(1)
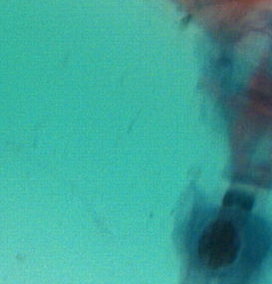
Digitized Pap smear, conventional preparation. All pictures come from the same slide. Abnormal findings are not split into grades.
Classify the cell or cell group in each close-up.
Seen here: not interpretable.
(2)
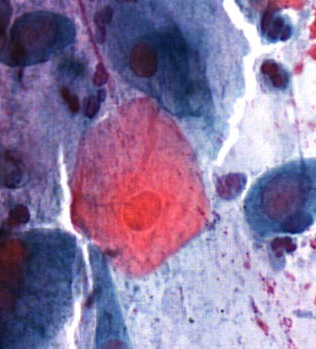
Interpretation: no epithelial abnormality (NILM).
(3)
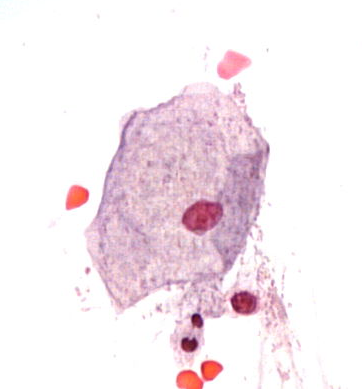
Read as no epithelial abnormality (NILM).
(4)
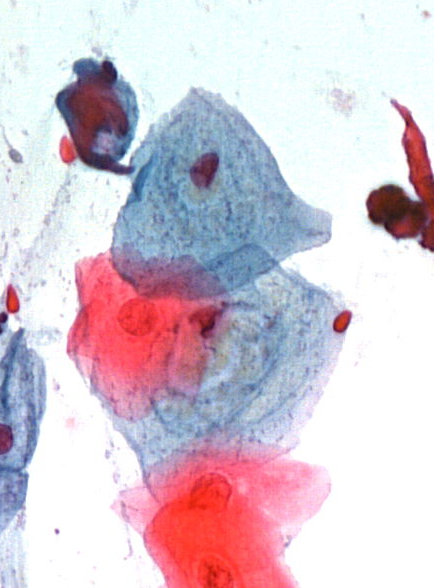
Read as no epithelial abnormality (NILM).
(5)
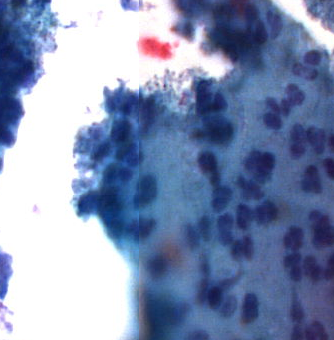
Not interpretable.
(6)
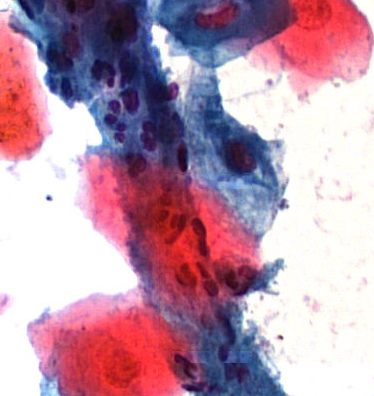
Seen here: no epithelial abnormality (NILM).